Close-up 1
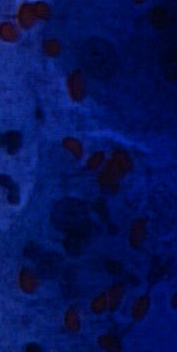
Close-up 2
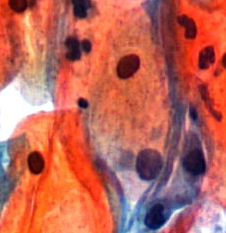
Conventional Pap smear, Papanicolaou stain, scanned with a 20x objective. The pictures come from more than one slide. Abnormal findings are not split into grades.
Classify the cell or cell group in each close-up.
Close-up 1: unsuitable for assessment
Close-up 2: negative for intraepithelial lesion or malignancy (NILM)